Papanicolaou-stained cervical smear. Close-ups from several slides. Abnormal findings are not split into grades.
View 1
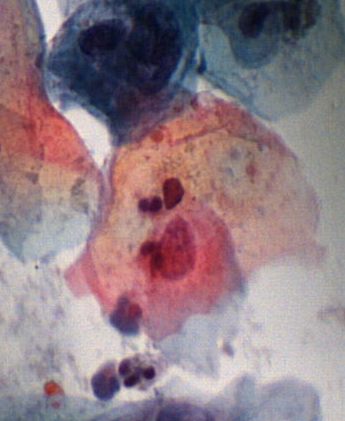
Screening result: abnormal cells (epithelial cell abnormality)
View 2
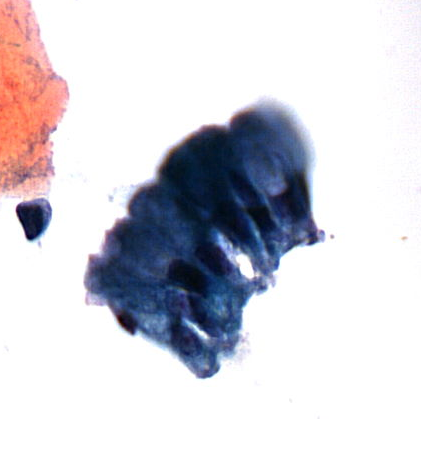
Screening result: negative for intraepithelial lesion or malignancy (NILM)
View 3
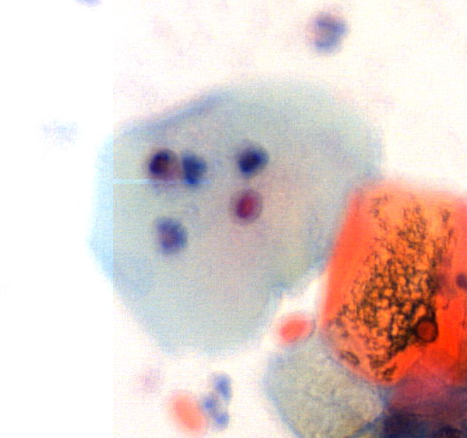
Screening result: not interpretable
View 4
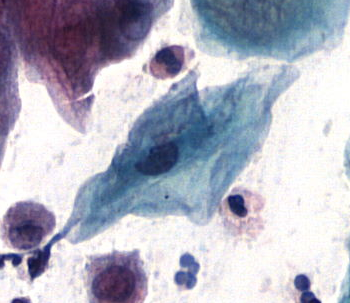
Screening result: abnormal cells (epithelial cell abnormality)